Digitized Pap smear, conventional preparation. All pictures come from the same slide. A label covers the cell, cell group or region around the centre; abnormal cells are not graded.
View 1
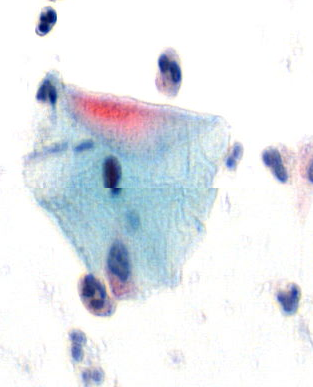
Negative for intraepithelial lesion or malignancy (NILM).
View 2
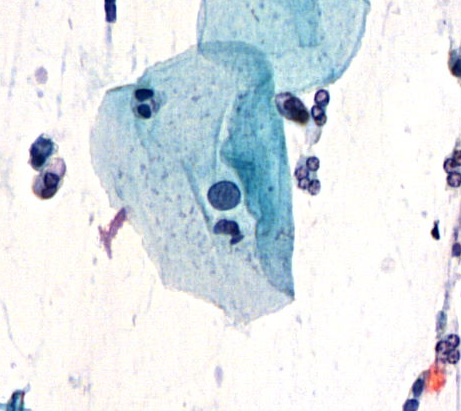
Seen here: negative for intraepithelial lesion or malignancy (NILM).
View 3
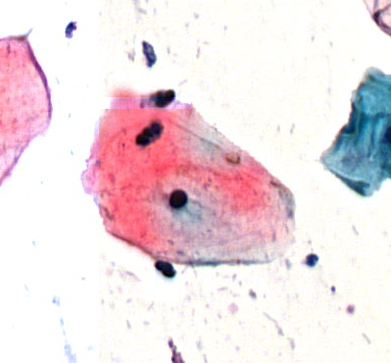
Interpretation: negative for intraepithelial lesion or malignancy (NILM).